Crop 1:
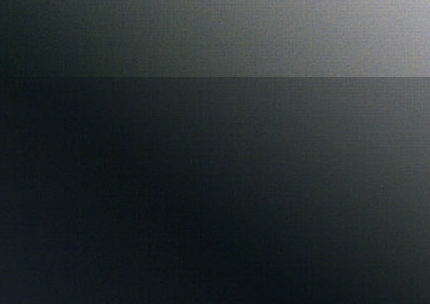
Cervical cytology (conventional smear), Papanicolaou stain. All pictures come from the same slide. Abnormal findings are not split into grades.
Seen here: unsuitable for assessment.
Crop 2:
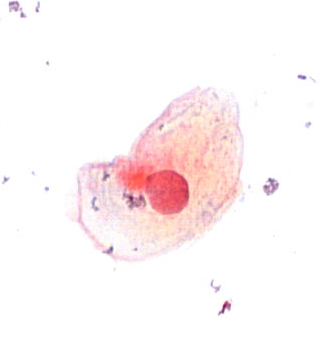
Classified as abnormal cells (epithelial cell abnormality).
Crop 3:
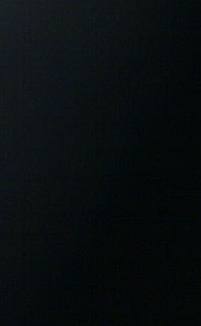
Unsuitable for assessment.
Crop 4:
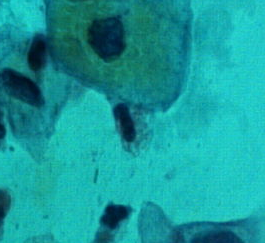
Seen here: unsuitable for assessment.
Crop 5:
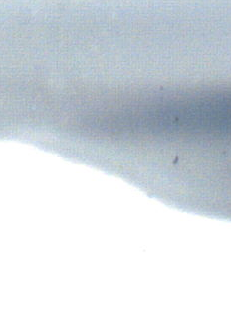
Seen here: unsuitable for assessment.